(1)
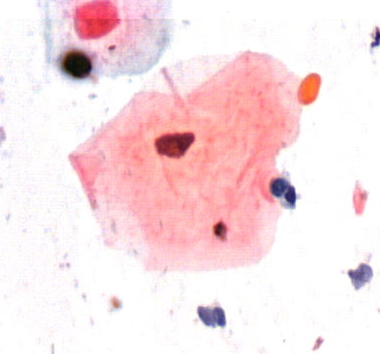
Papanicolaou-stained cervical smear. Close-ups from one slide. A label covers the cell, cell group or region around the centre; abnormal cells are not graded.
Classified as normal cells (NILM).
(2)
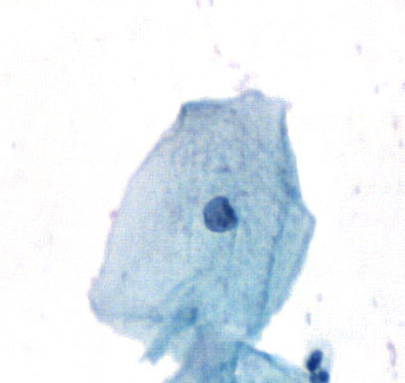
Interpretation: normal cells (NILM).
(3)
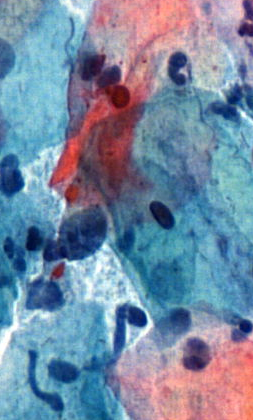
Interpretation: normal cells (NILM).
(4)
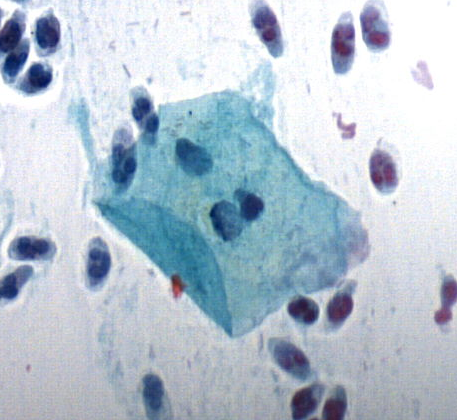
Classified as normal cells (NILM).